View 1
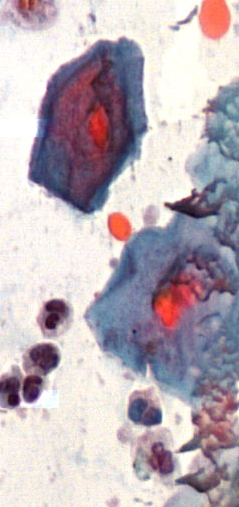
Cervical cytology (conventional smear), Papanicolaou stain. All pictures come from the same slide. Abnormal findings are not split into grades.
Read as normal, NILM.
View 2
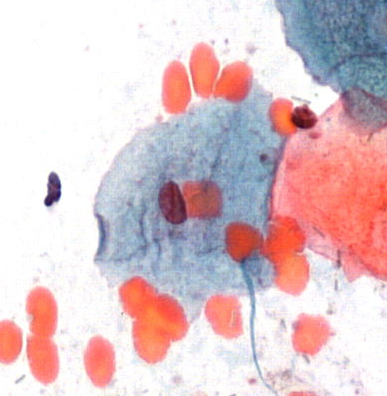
Classified as normal, NILM.
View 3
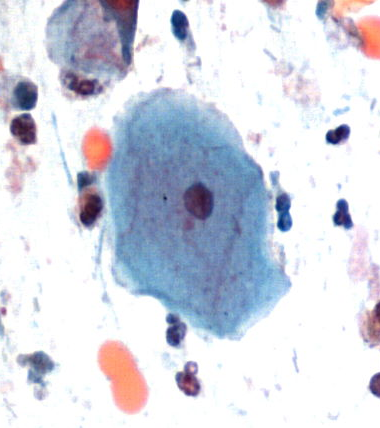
Classified as normal, NILM.
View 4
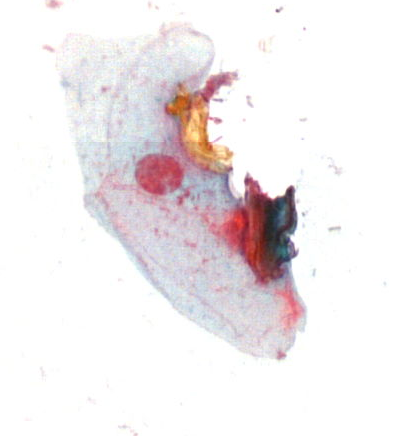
Normal, NILM.
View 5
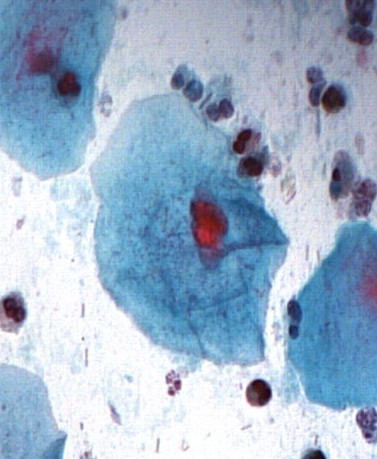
Read as normal, NILM.